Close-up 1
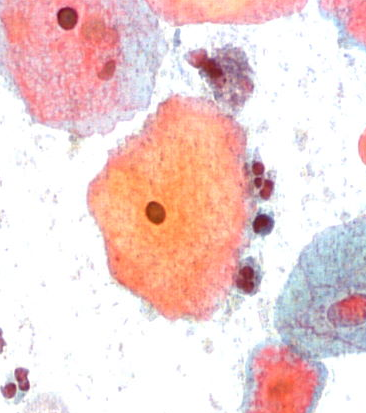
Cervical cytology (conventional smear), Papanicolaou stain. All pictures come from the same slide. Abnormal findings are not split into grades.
Negative for intraepithelial lesion or malignancy (NILM).
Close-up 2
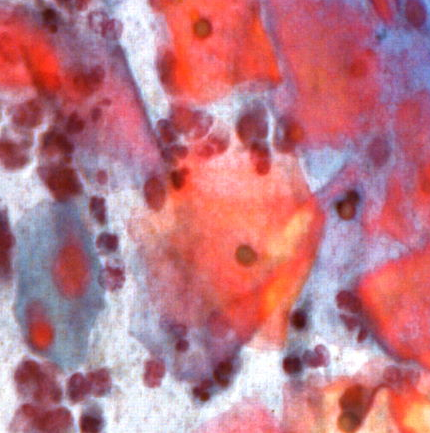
Seen here: negative for intraepithelial lesion or malignancy (NILM).
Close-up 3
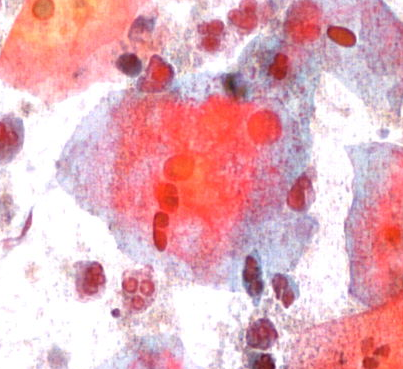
Negative for intraepithelial lesion or malignancy (NILM).
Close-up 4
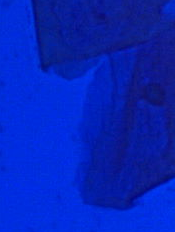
Read as not suitable for evaluation.
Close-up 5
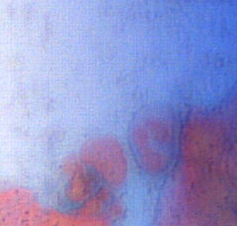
Classified as not suitable for evaluation.
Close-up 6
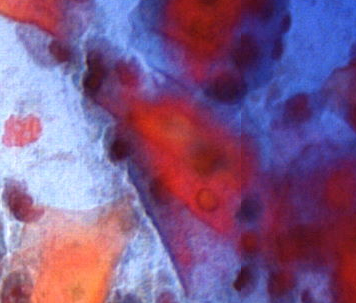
Read as not suitable for evaluation.
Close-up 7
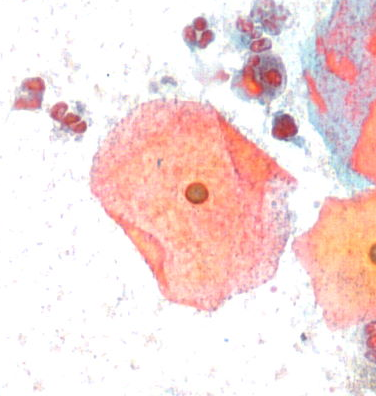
Interpretation: negative for intraepithelial lesion or malignancy (NILM).
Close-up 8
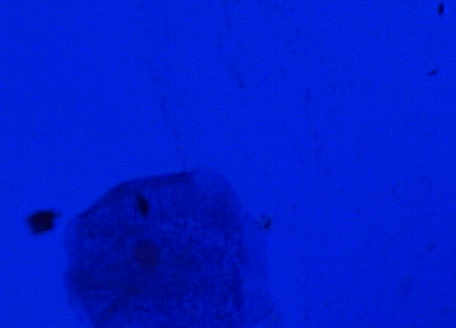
Read as not suitable for evaluation.